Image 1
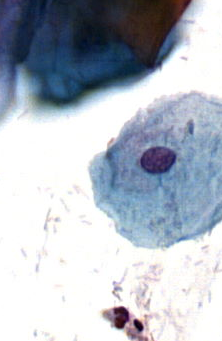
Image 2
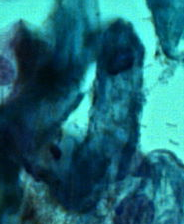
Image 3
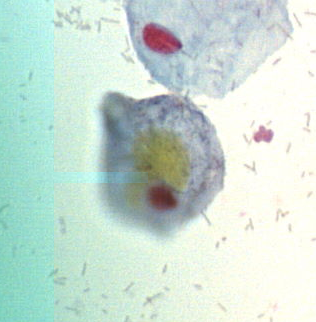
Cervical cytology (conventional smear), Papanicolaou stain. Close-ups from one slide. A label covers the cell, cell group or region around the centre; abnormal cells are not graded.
Image 1: negative for intraepithelial lesion or malignancy (NILM)
Image 2: not suitable for evaluation
Image 3: not suitable for evaluation